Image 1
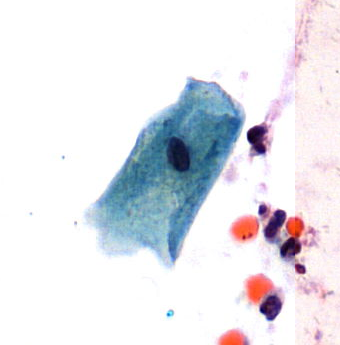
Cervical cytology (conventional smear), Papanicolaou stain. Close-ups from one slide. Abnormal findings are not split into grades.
Screening result: normal, NILM
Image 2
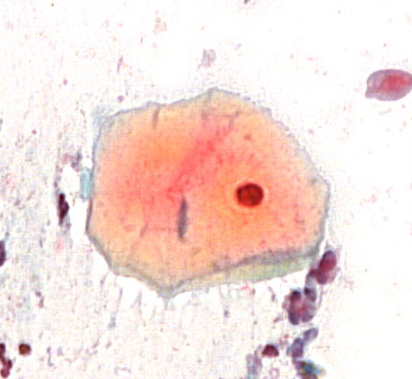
Screening result: normal, NILM
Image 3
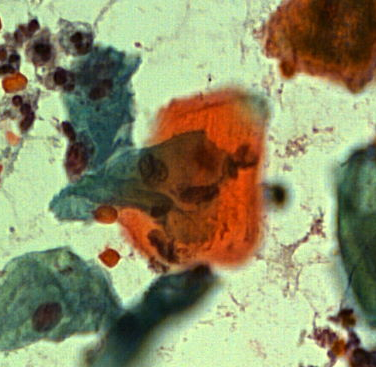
Screening result: normal, NILM
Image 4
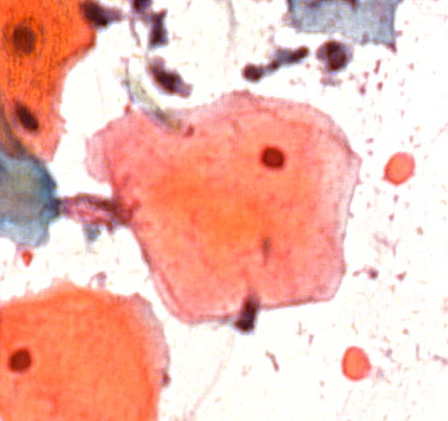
Screening result: normal, NILM